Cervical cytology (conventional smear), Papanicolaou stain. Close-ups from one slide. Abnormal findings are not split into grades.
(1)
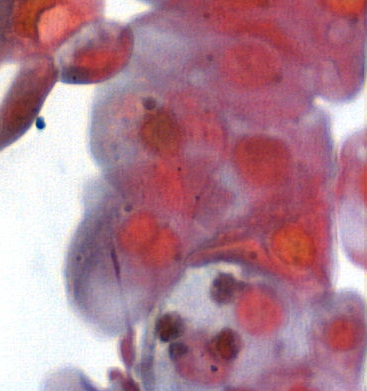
Seen here: abnormal cells (epithelial cell abnormality).
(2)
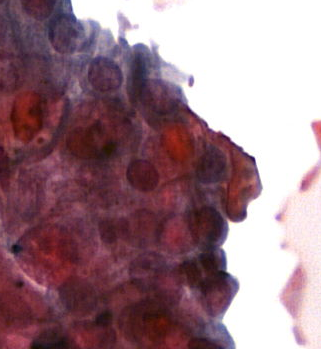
Read as abnormal cells (epithelial cell abnormality).
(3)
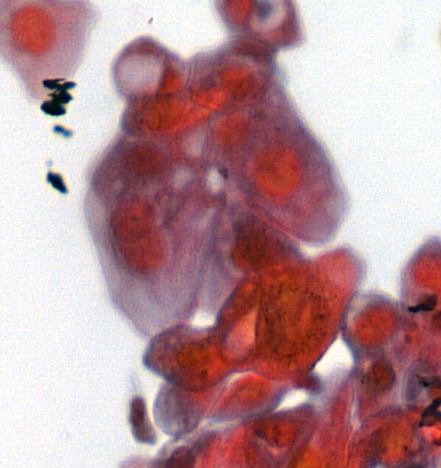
Seen here: abnormal cells (epithelial cell abnormality).
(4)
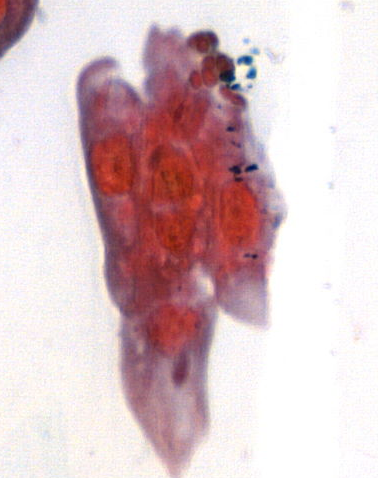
Abnormal cells (epithelial cell abnormality).
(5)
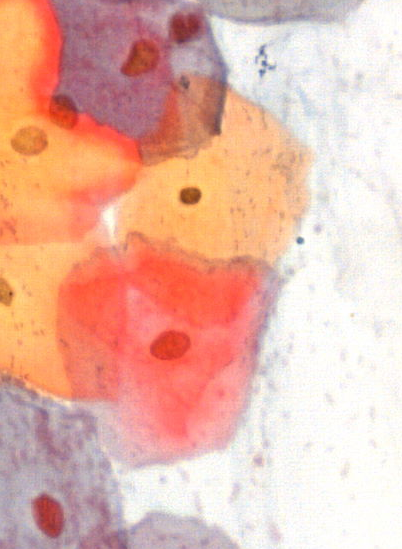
Seen here: no epithelial abnormality (NILM).